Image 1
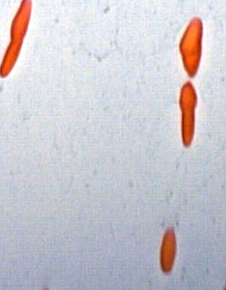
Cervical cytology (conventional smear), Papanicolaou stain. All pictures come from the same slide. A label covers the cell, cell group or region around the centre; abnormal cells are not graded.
Interpretation: not suitable for evaluation.
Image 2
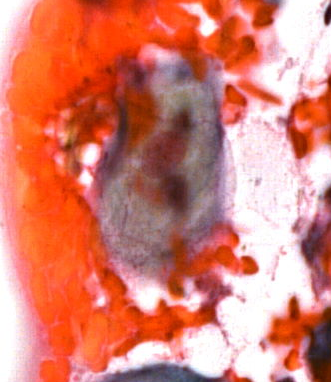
Seen here: not suitable for evaluation.
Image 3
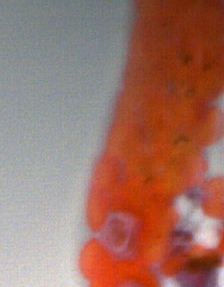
Not suitable for evaluation.
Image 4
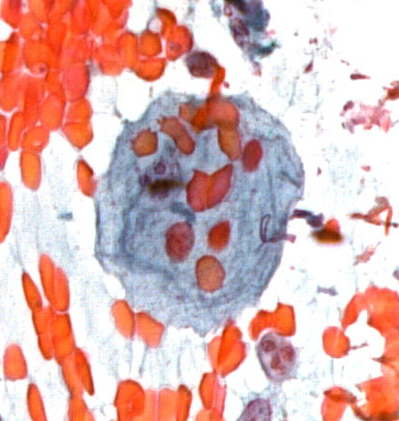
Negative for intraepithelial lesion or malignancy (NILM).
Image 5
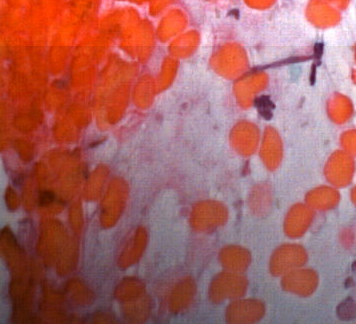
Read as not suitable for evaluation.
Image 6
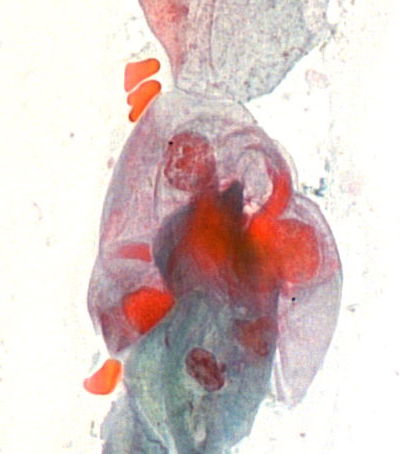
Seen here: abnormal epithelial cells.
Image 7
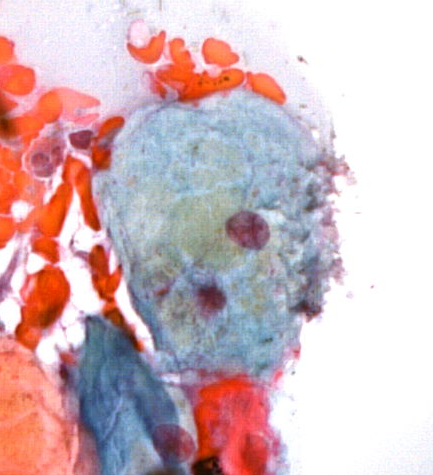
Read as negative for intraepithelial lesion or malignancy (NILM).
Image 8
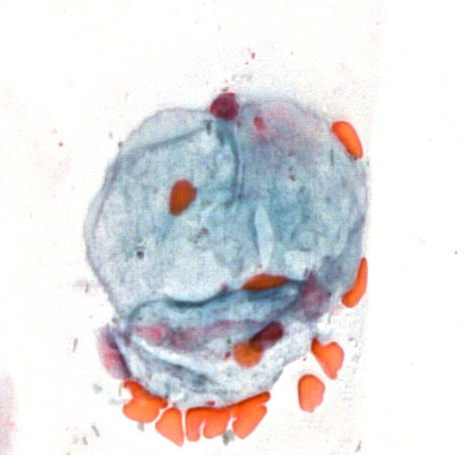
Seen here: not suitable for evaluation.